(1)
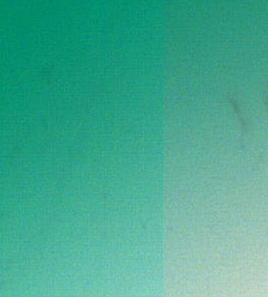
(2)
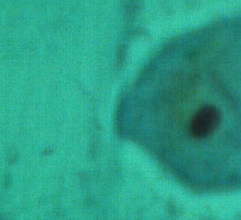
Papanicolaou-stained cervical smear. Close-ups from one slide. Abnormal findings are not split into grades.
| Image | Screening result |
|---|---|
| 1 | not suitable for evaluation |
| 2 | not suitable for evaluation |